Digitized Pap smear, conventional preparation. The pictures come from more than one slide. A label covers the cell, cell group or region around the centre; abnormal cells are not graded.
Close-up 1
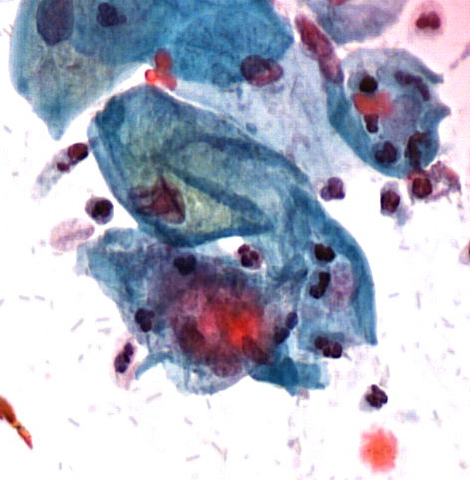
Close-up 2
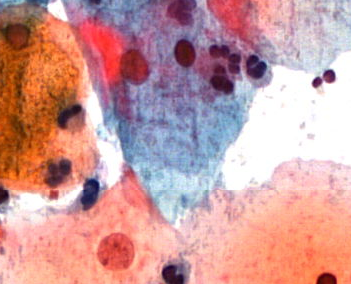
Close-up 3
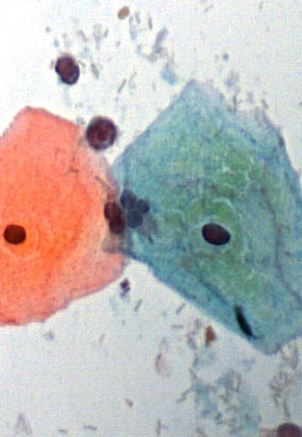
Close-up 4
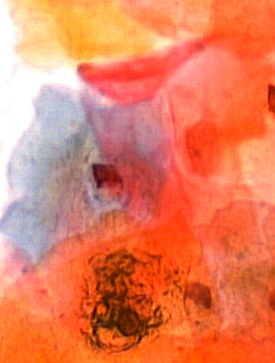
Close-up 1: abnormal epithelial cells
Close-up 2: no epithelial abnormality (NILM)
Close-up 3: no epithelial abnormality (NILM)
Close-up 4: no epithelial abnormality (NILM)